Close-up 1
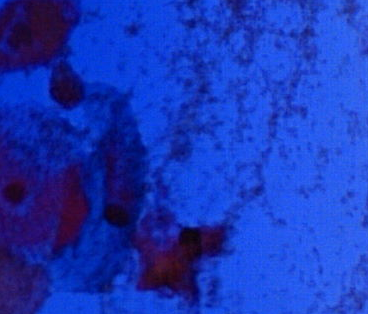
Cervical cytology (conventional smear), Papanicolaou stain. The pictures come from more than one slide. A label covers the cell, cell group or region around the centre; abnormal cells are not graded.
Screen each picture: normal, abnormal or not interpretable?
Seen here: unsuitable for assessment.
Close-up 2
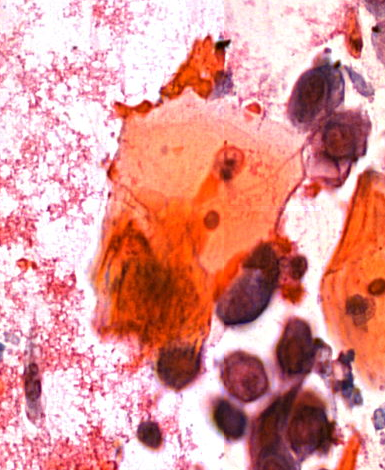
Interpretation: normal cells (NILM).
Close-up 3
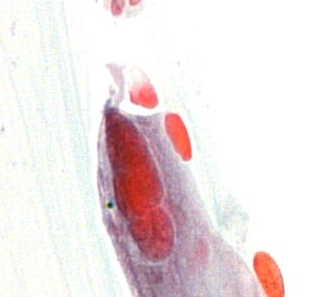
Classified as abnormal cells (epithelial cell abnormality).